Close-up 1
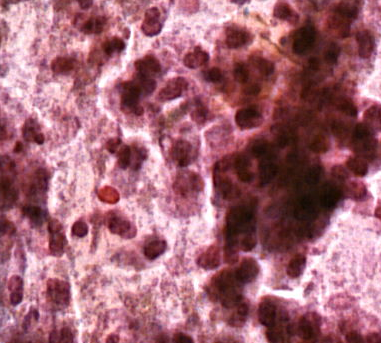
Digitized Pap smear, conventional preparation.
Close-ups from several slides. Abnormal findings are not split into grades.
Classified as not suitable for evaluation.
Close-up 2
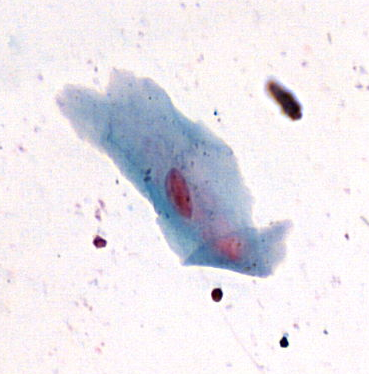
Normal, NILM.
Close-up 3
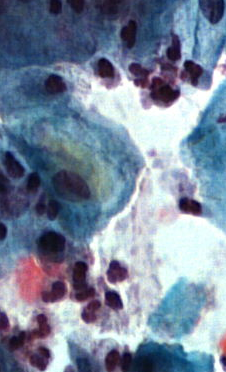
Seen here: normal, NILM.